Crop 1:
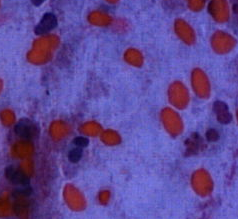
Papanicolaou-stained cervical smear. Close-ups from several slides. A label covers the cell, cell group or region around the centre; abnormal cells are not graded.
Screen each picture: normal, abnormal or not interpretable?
Seen here: not interpretable.
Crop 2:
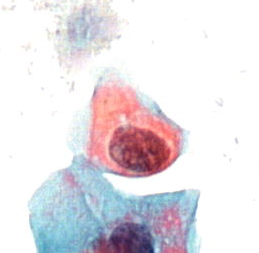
Seen here: epithelial cell abnormality.
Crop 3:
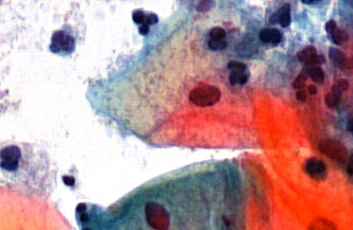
Read as no epithelial abnormality (NILM).
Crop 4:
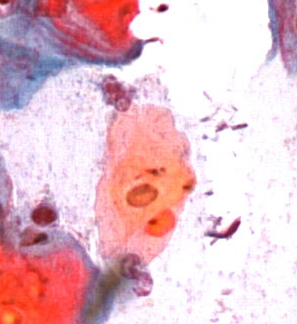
Classified as no epithelial abnormality (NILM).
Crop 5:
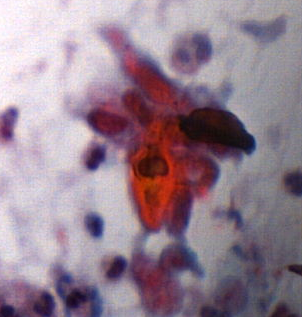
Classified as not interpretable.